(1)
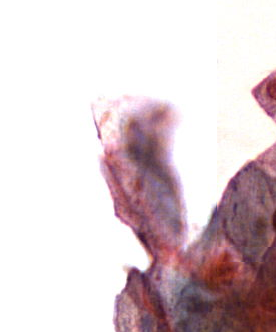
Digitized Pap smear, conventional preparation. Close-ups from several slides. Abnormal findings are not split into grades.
Classified as unsuitable for assessment.
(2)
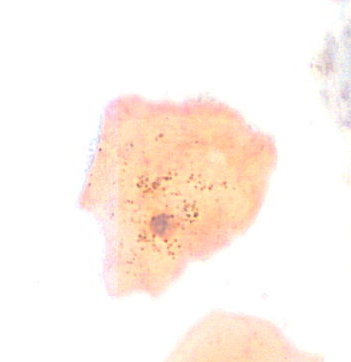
Interpretation: unsuitable for assessment.
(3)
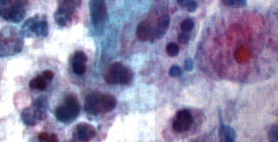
Unsuitable for assessment.
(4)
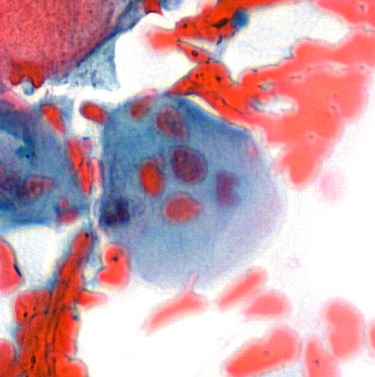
Read as unsuitable for assessment.
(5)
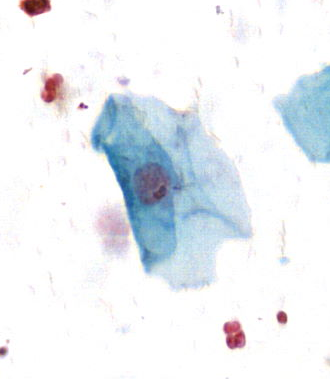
Classified as normal cells (NILM).
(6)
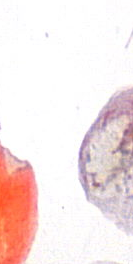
Classified as unsuitable for assessment.